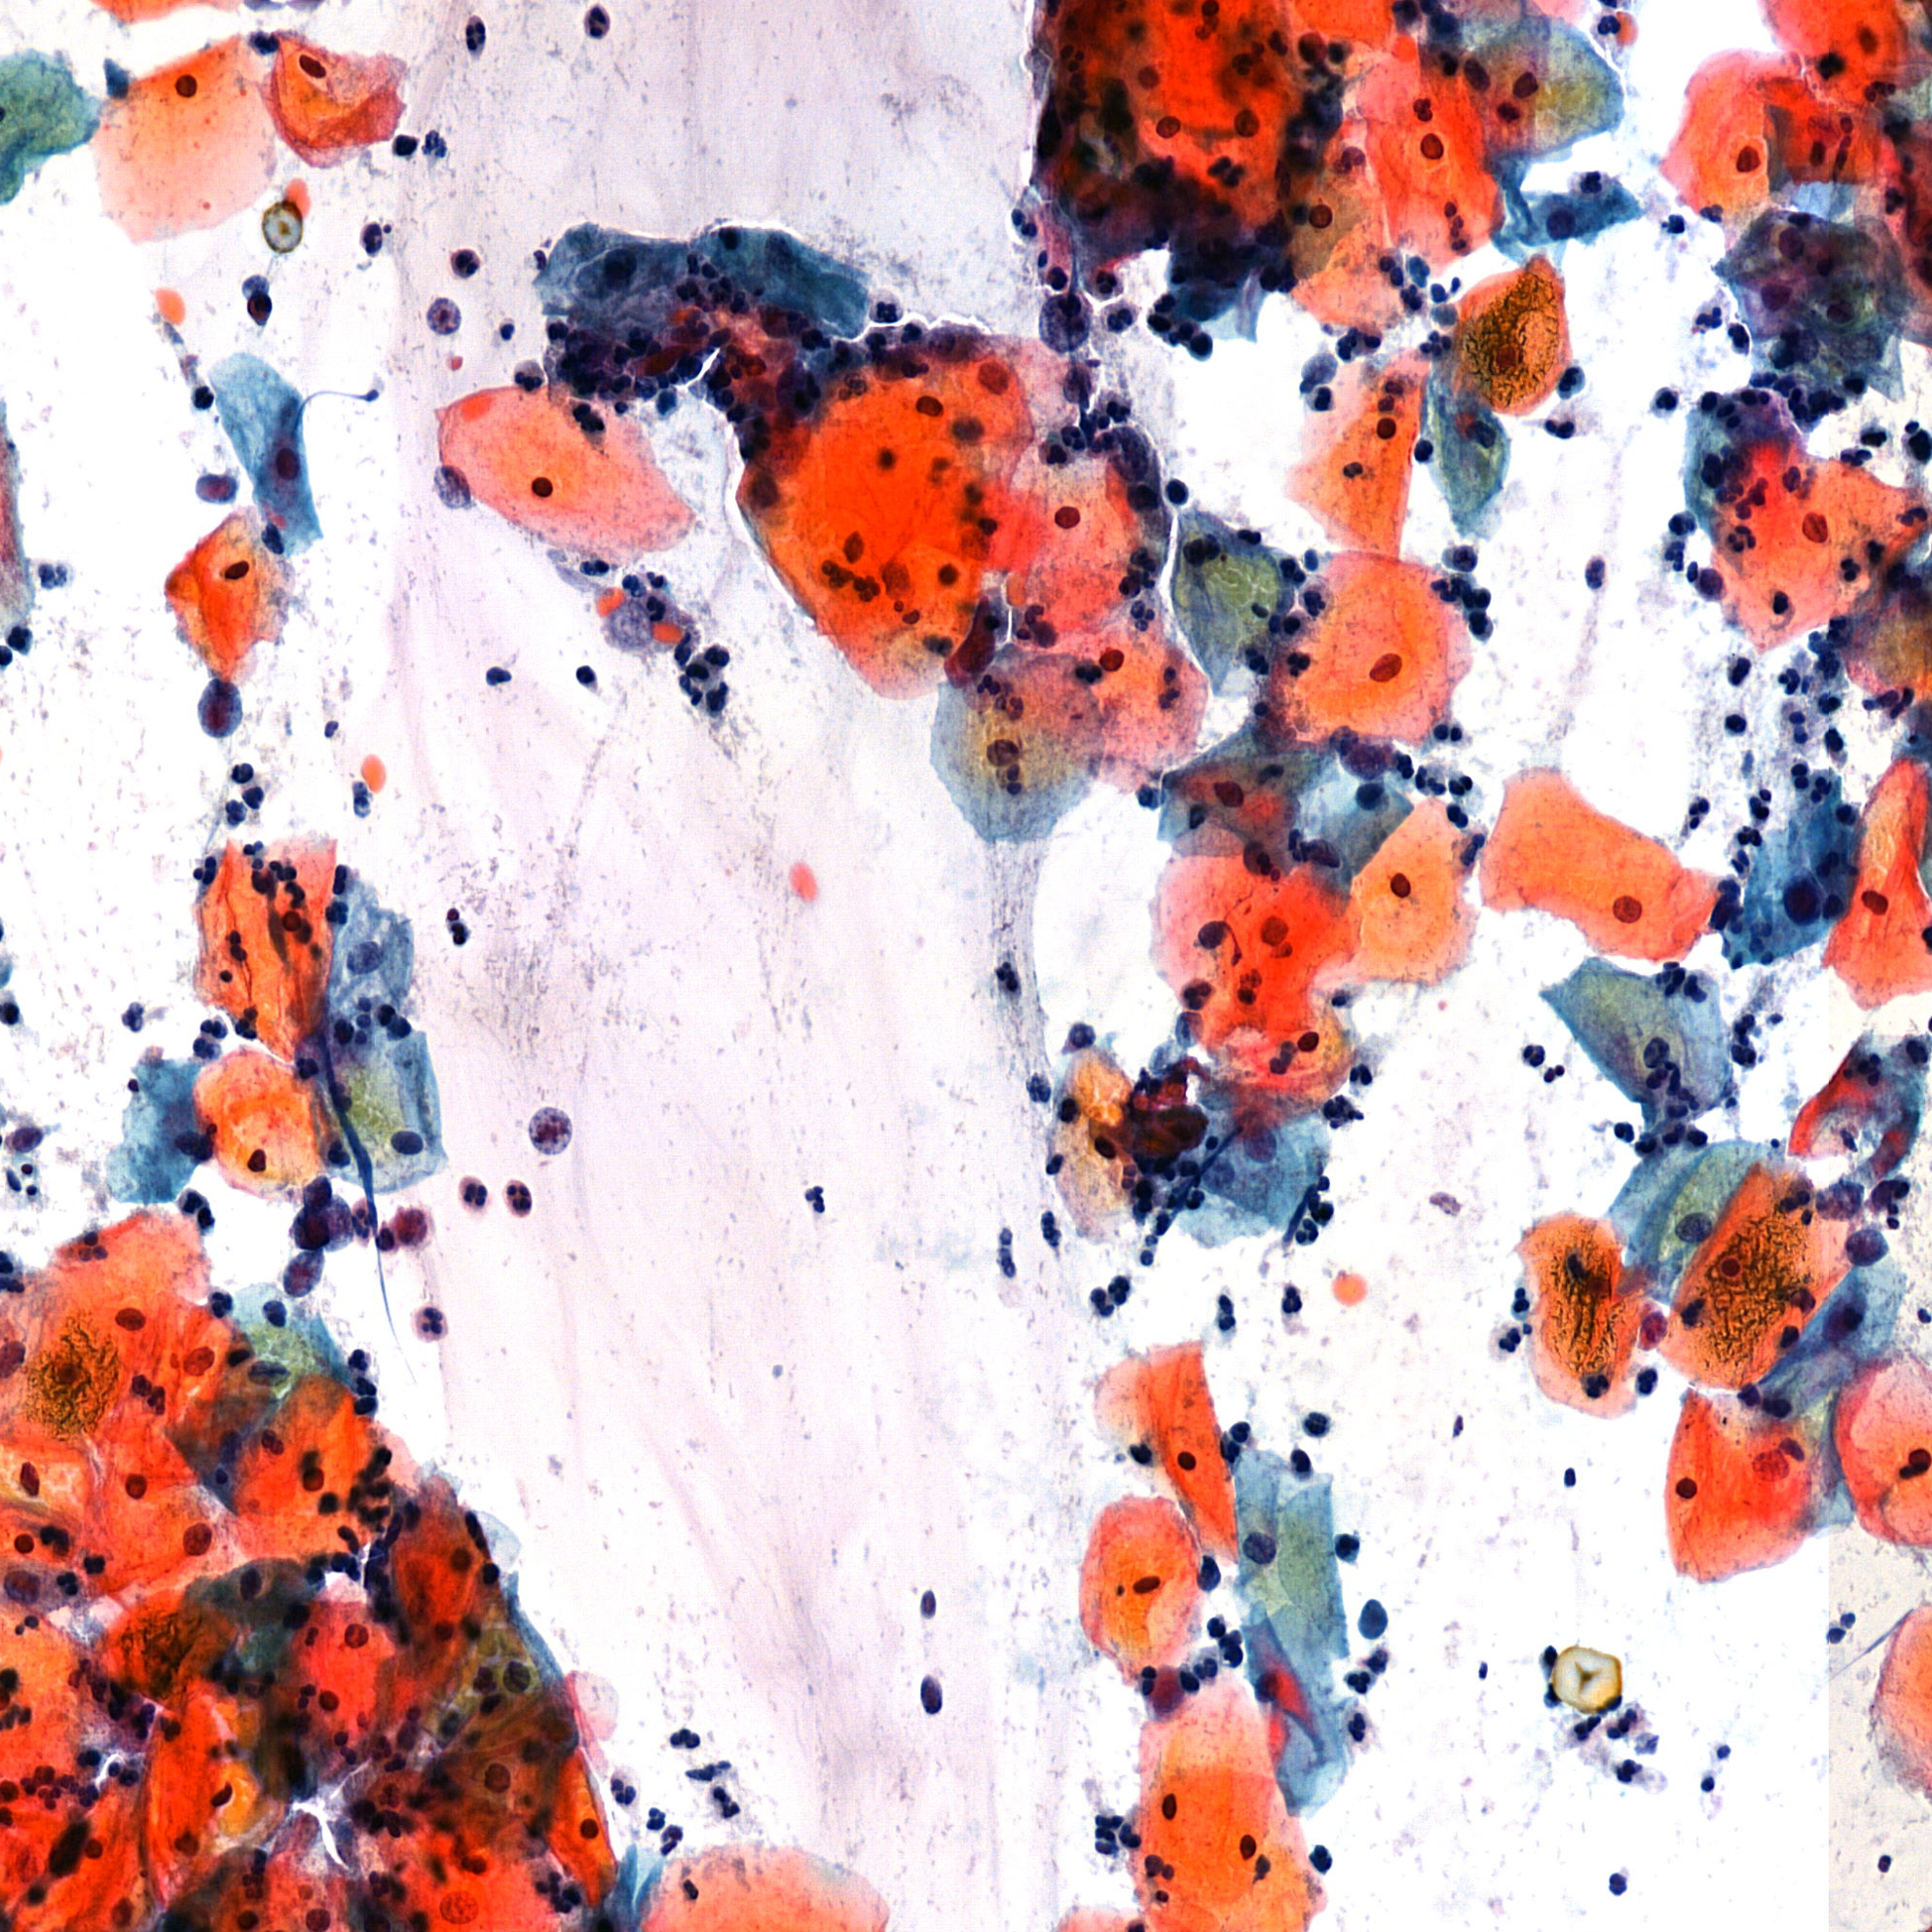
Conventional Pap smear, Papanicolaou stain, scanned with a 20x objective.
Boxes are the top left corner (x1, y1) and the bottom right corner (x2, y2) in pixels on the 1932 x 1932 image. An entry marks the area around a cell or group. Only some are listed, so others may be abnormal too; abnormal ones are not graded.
Abnormal epithelial cells: x1=530, y1=196, x2=744, y2=400
Normal, NILM: x1=1763, y1=480, x2=1932, y2=778; x1=831, y1=543, x2=1220, y2=933; x1=218, y1=943, x2=528, y2=1260
Not interpretable: x1=0, y1=0, x2=191, y2=292